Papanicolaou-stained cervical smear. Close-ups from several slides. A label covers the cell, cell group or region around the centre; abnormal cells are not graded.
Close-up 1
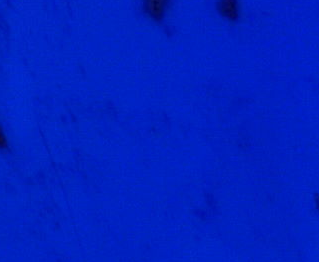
Interpretation: unsuitable for assessment.
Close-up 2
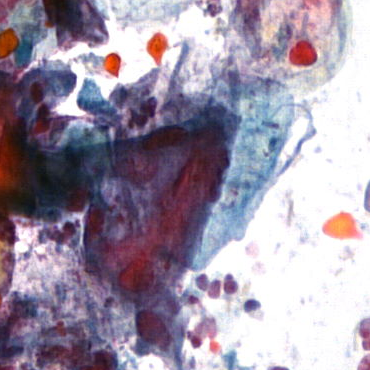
Classified as unsuitable for assessment.
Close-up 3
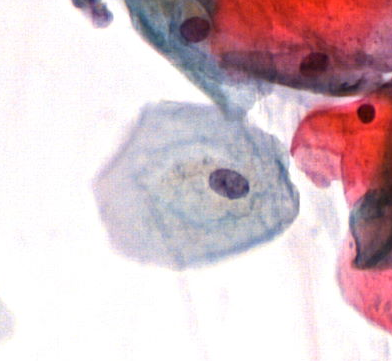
Interpretation: normal cells (NILM).
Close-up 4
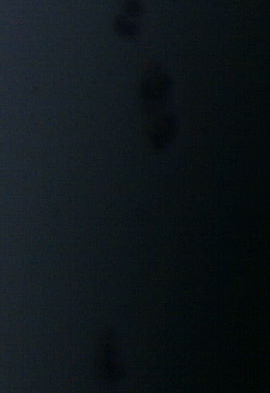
Classified as unsuitable for assessment.
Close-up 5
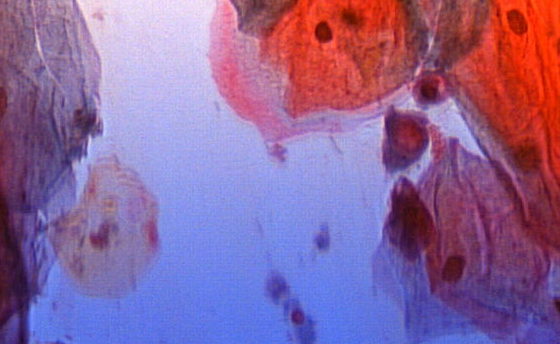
Interpretation: normal cells (NILM).
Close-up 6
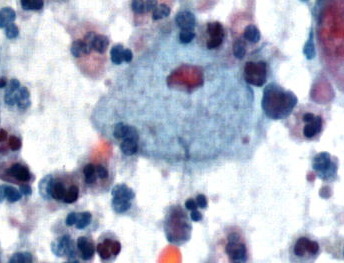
Unsuitable for assessment.
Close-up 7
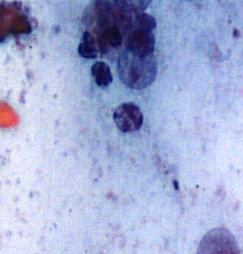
Interpretation: unsuitable for assessment.
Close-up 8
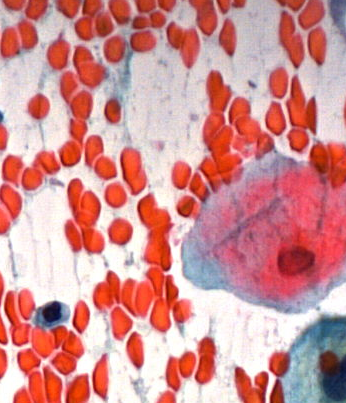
Normal cells (NILM).